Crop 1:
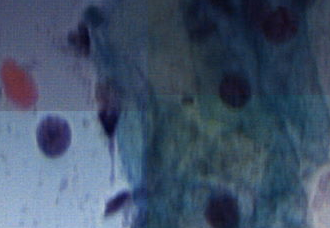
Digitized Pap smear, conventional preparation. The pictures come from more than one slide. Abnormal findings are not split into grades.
Seen here: normal cells (NILM).
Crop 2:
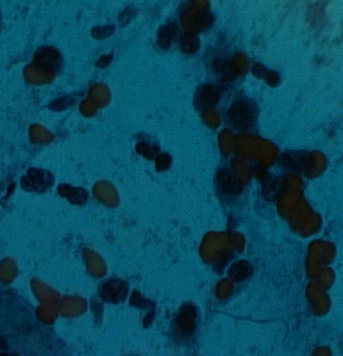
Not interpretable.
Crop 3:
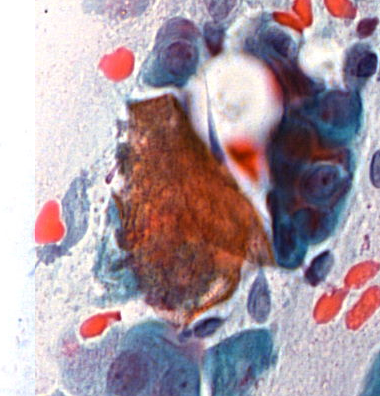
Interpretation: normal cells (NILM).